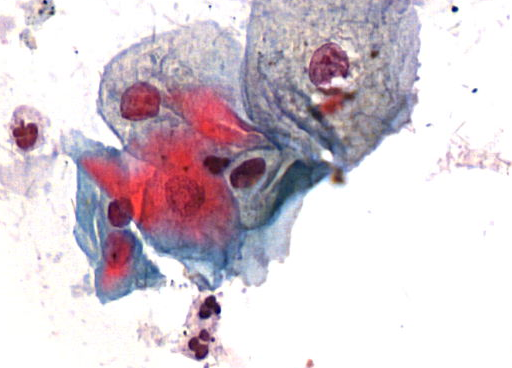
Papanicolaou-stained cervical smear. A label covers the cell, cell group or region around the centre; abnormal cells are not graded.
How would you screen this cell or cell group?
Seen here: negative for intraepithelial lesion or malignancy (NILM).